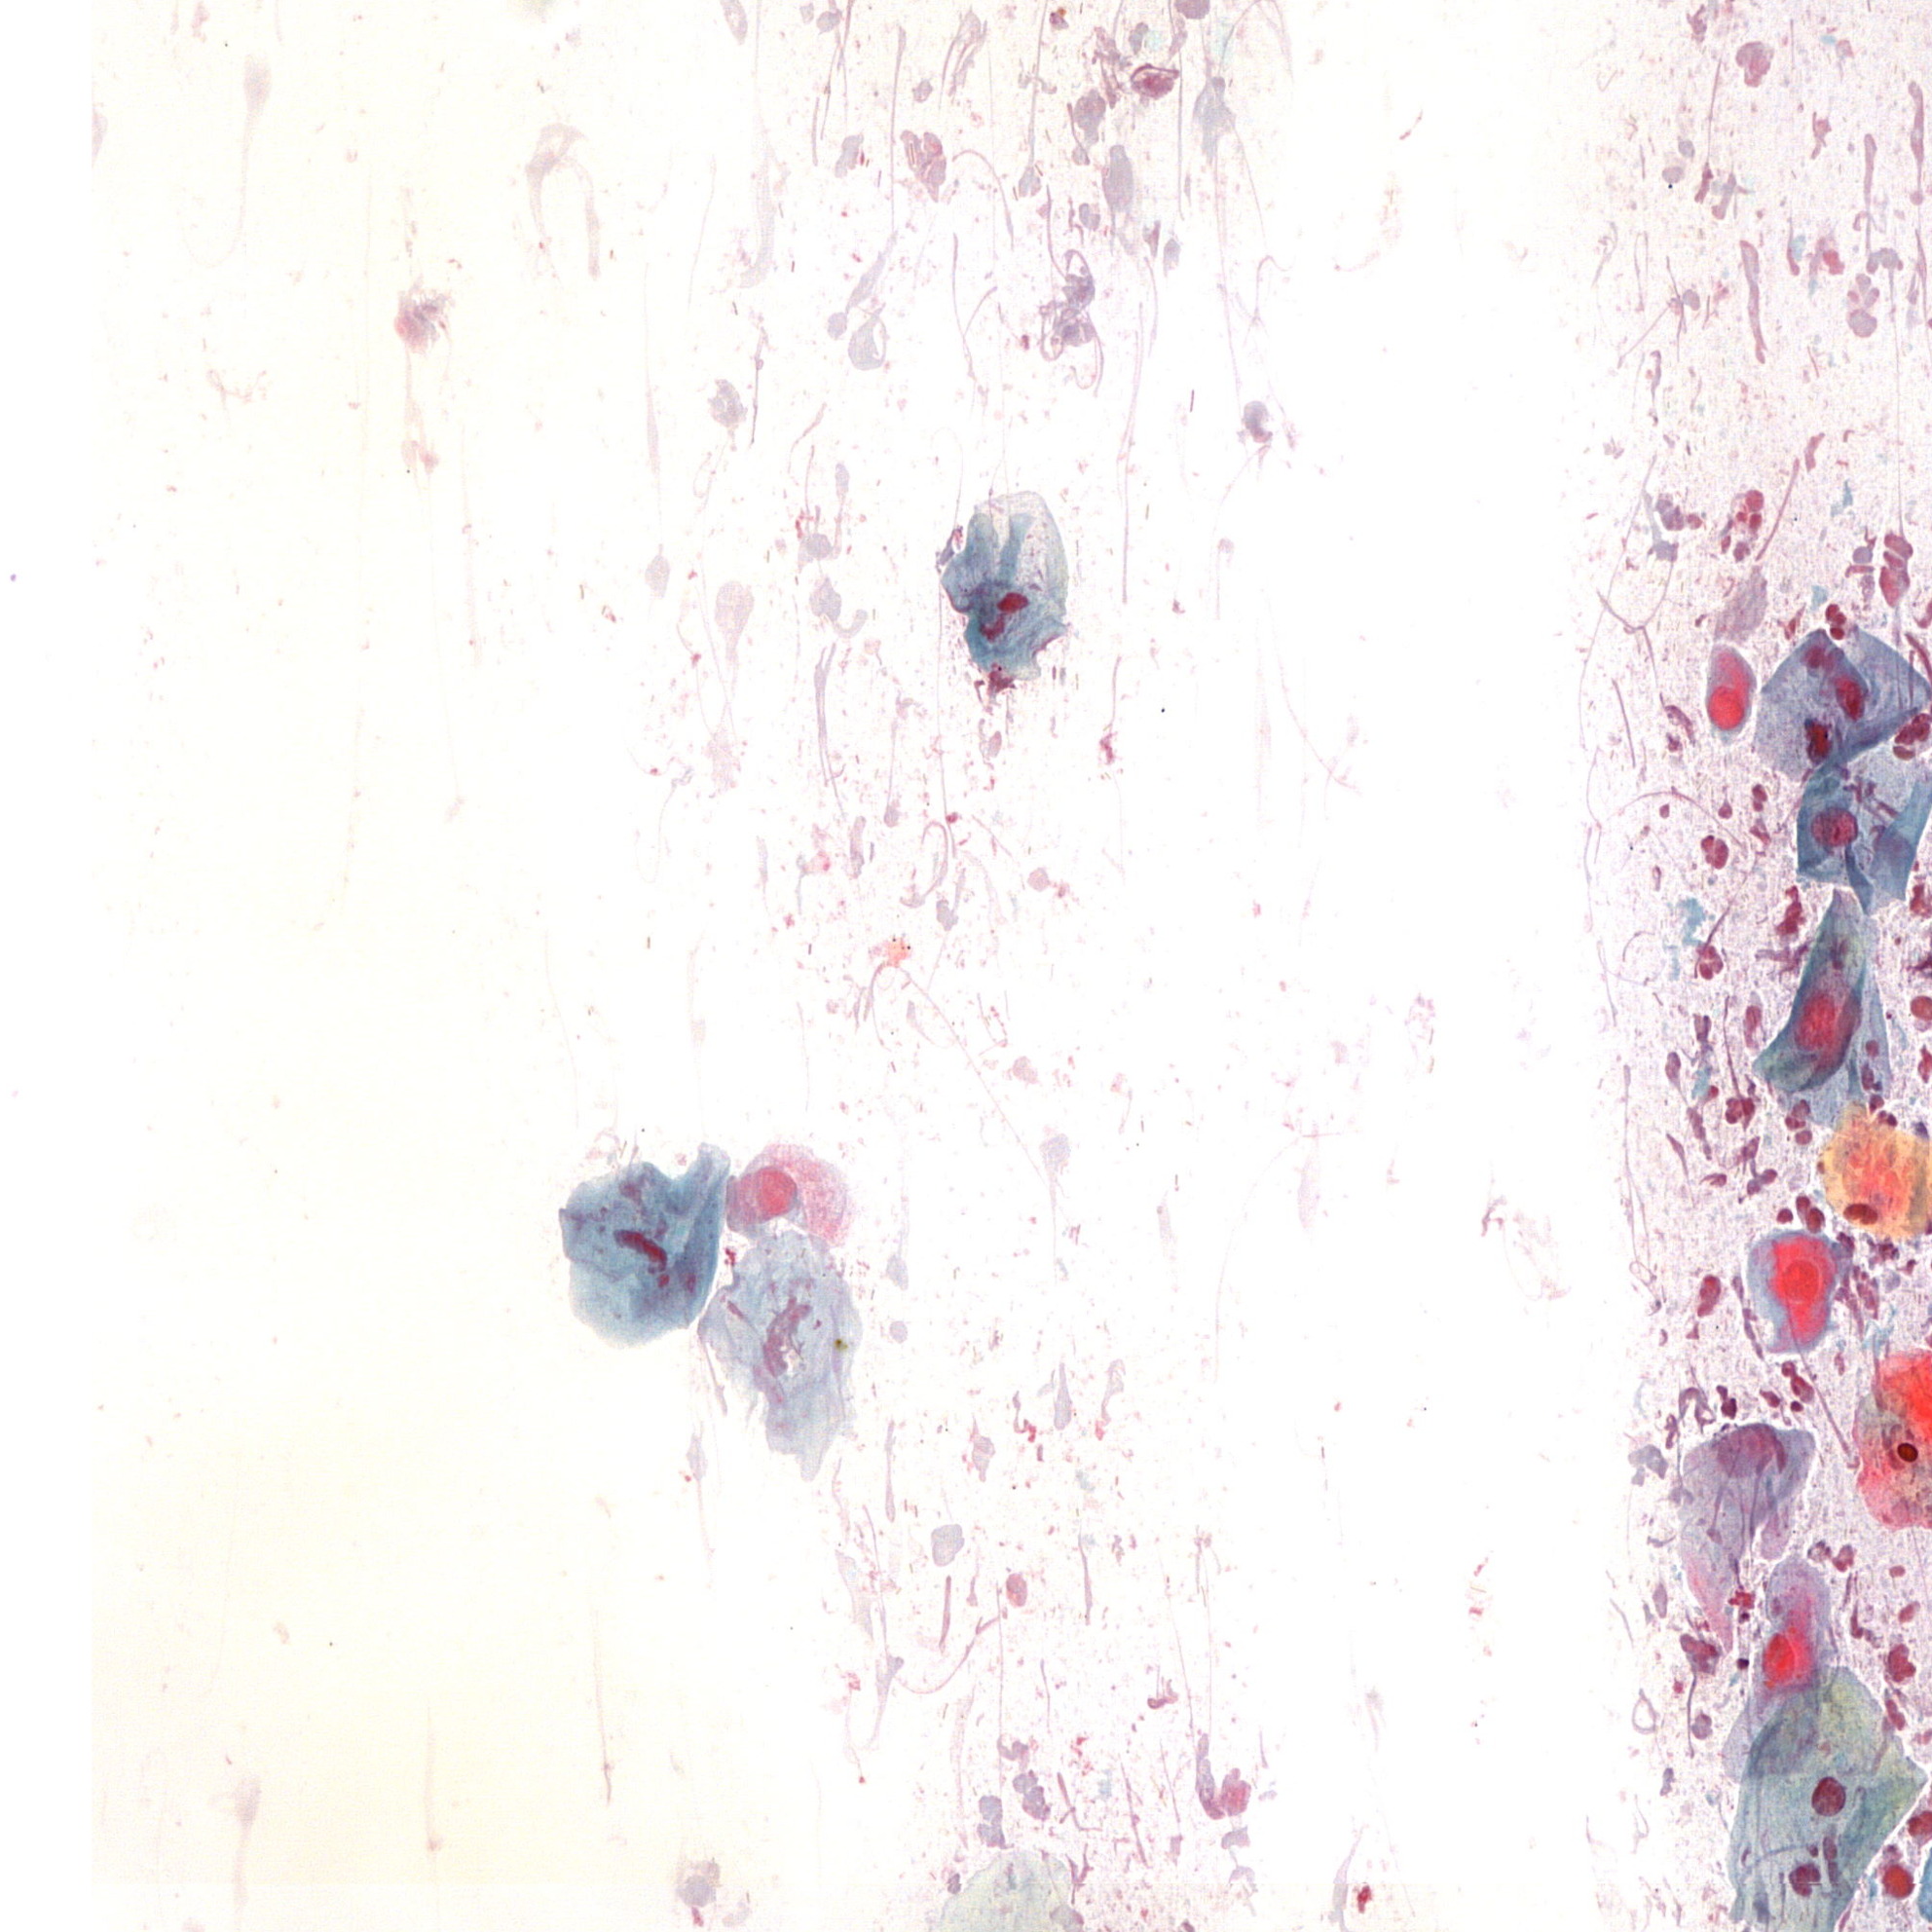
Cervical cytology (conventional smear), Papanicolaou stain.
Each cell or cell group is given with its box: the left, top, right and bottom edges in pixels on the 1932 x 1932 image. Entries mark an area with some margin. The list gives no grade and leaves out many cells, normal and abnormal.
1. Negative for intraepithelial lesion or malignancy (NILM): left=860, top=442, right=1152, bottom=771
2. Negative for intraepithelial lesion or malignancy (NILM): left=1671, top=551, right=1932, bottom=986
3. Epithelial cell abnormality: left=1679, top=842, right=1932, bottom=1209